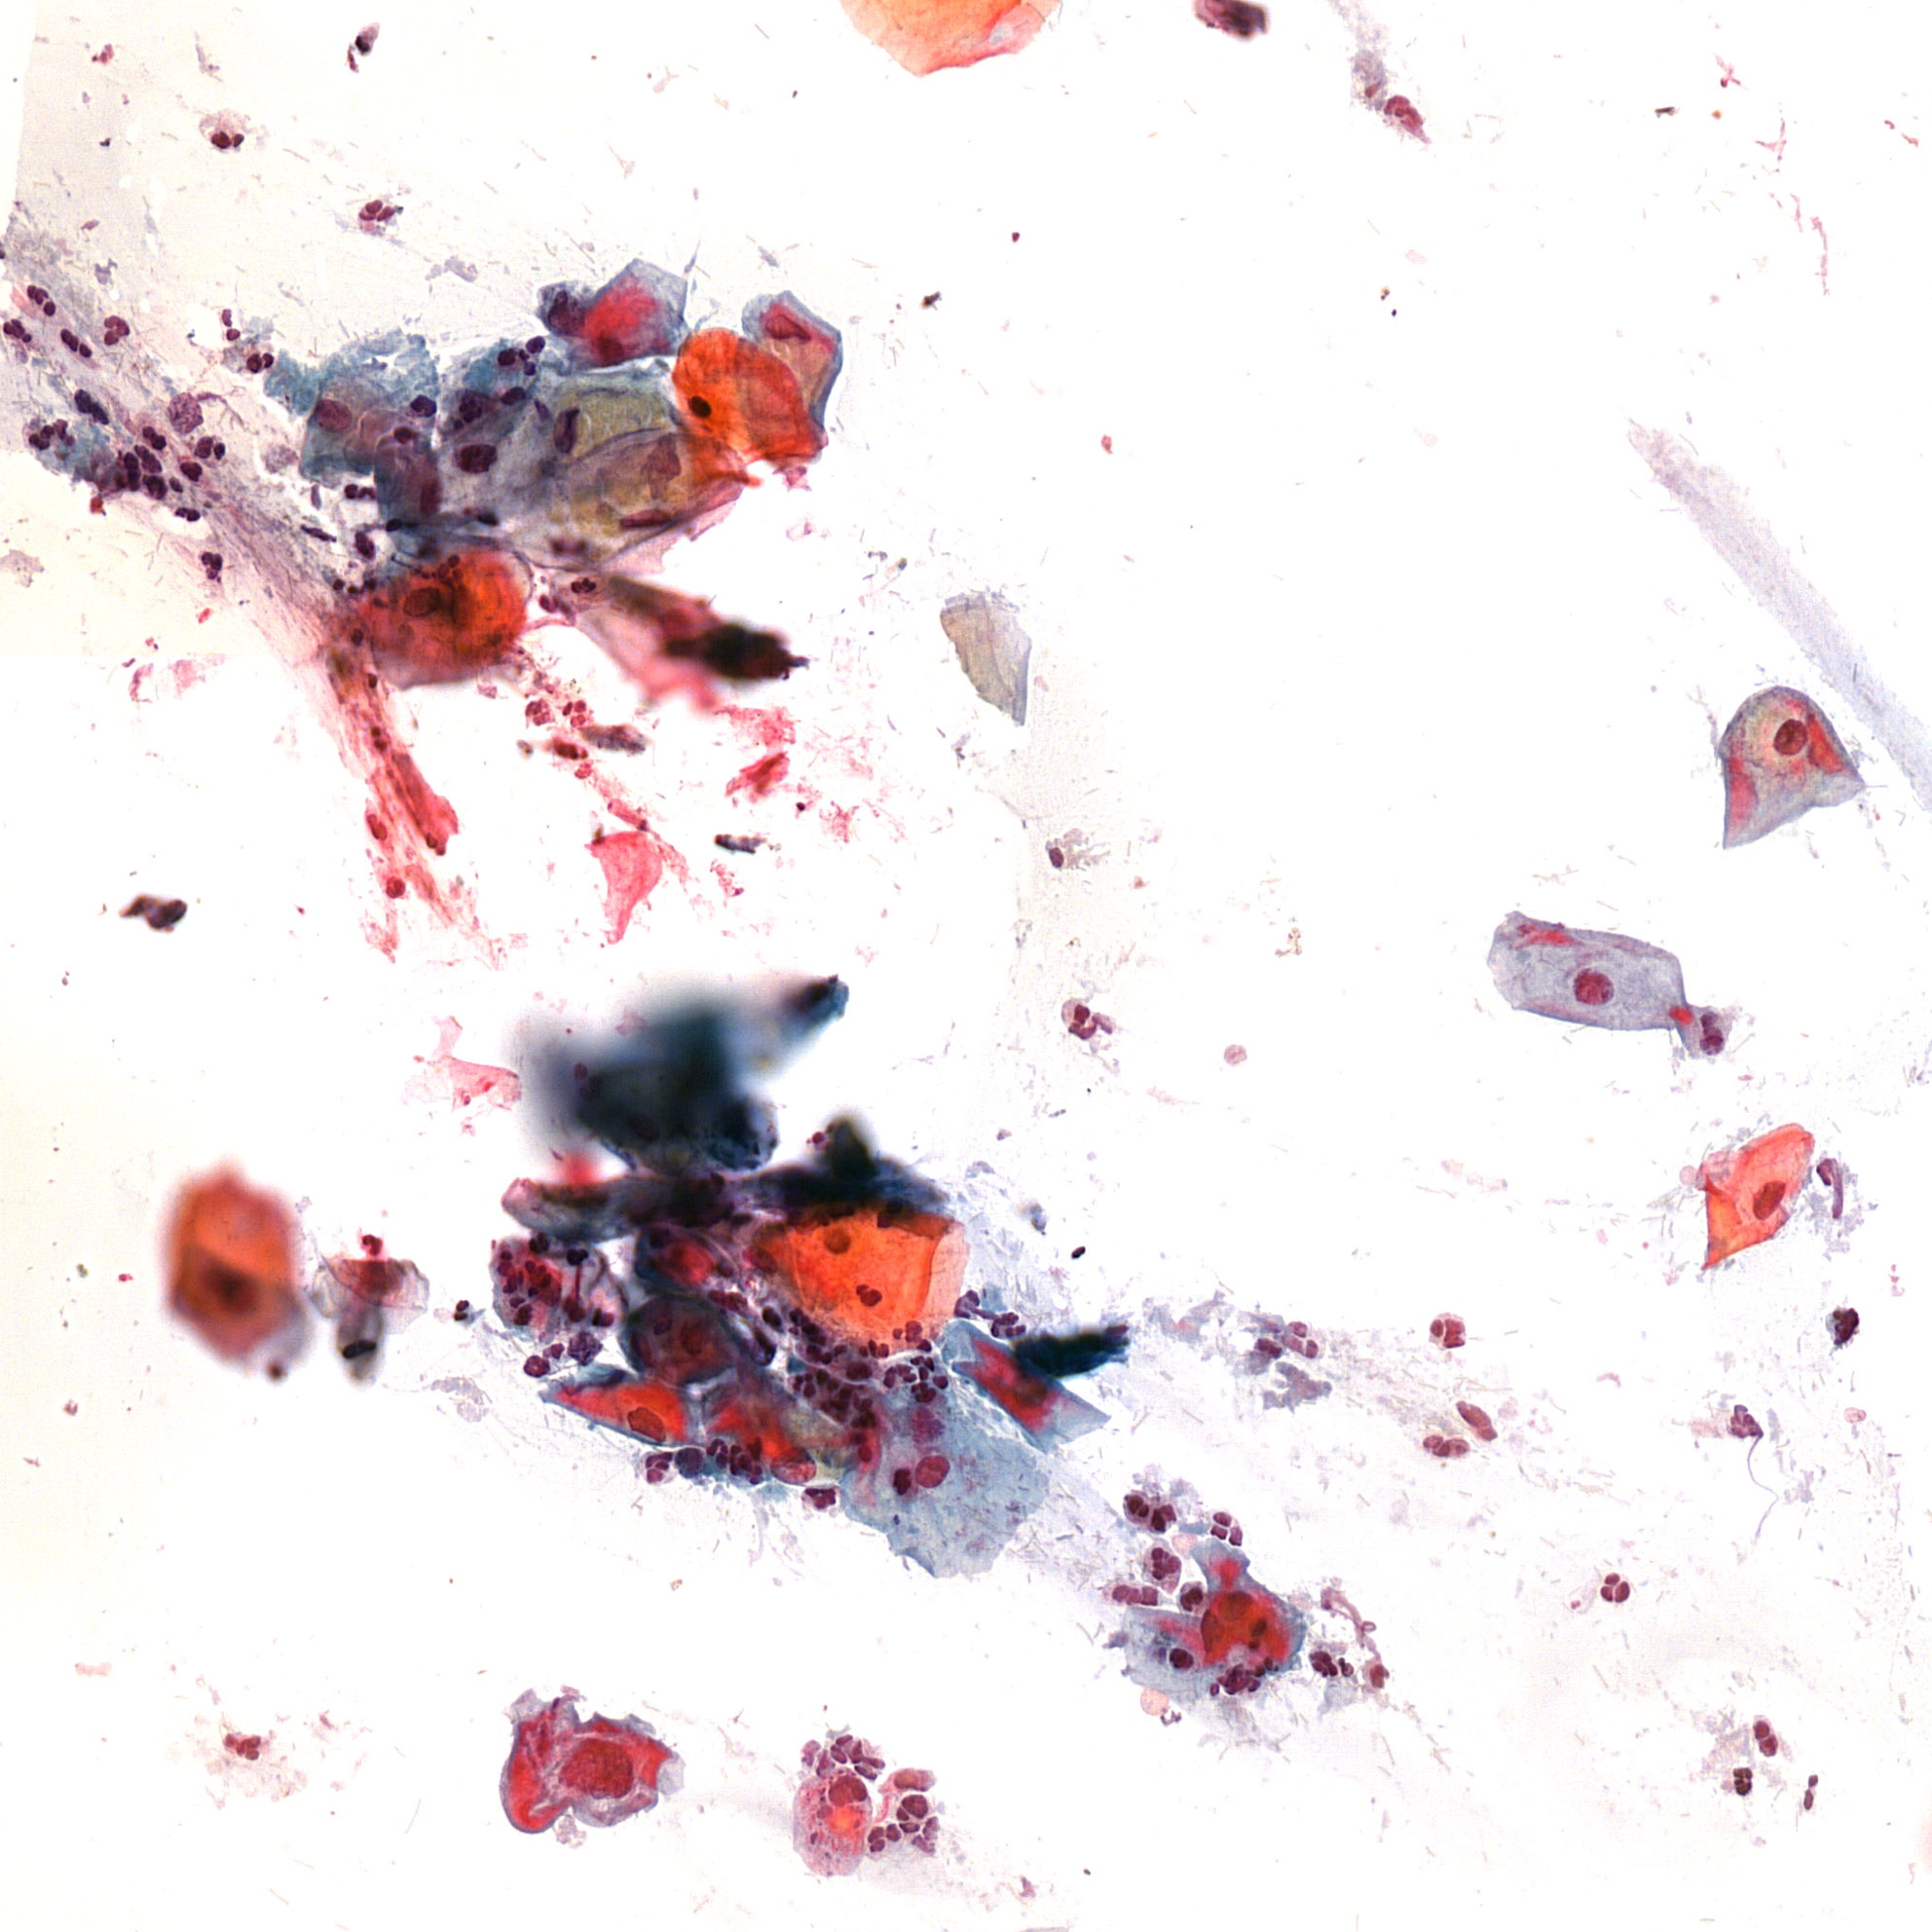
Conventional Pap smear, Papanicolaou stain, scanned with a 20x objective.
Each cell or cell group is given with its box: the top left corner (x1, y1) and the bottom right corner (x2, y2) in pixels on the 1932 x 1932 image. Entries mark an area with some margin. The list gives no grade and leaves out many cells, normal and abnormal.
Abnormal epithelial cells at x1=433, y1=1623, x2=741, y2=1896